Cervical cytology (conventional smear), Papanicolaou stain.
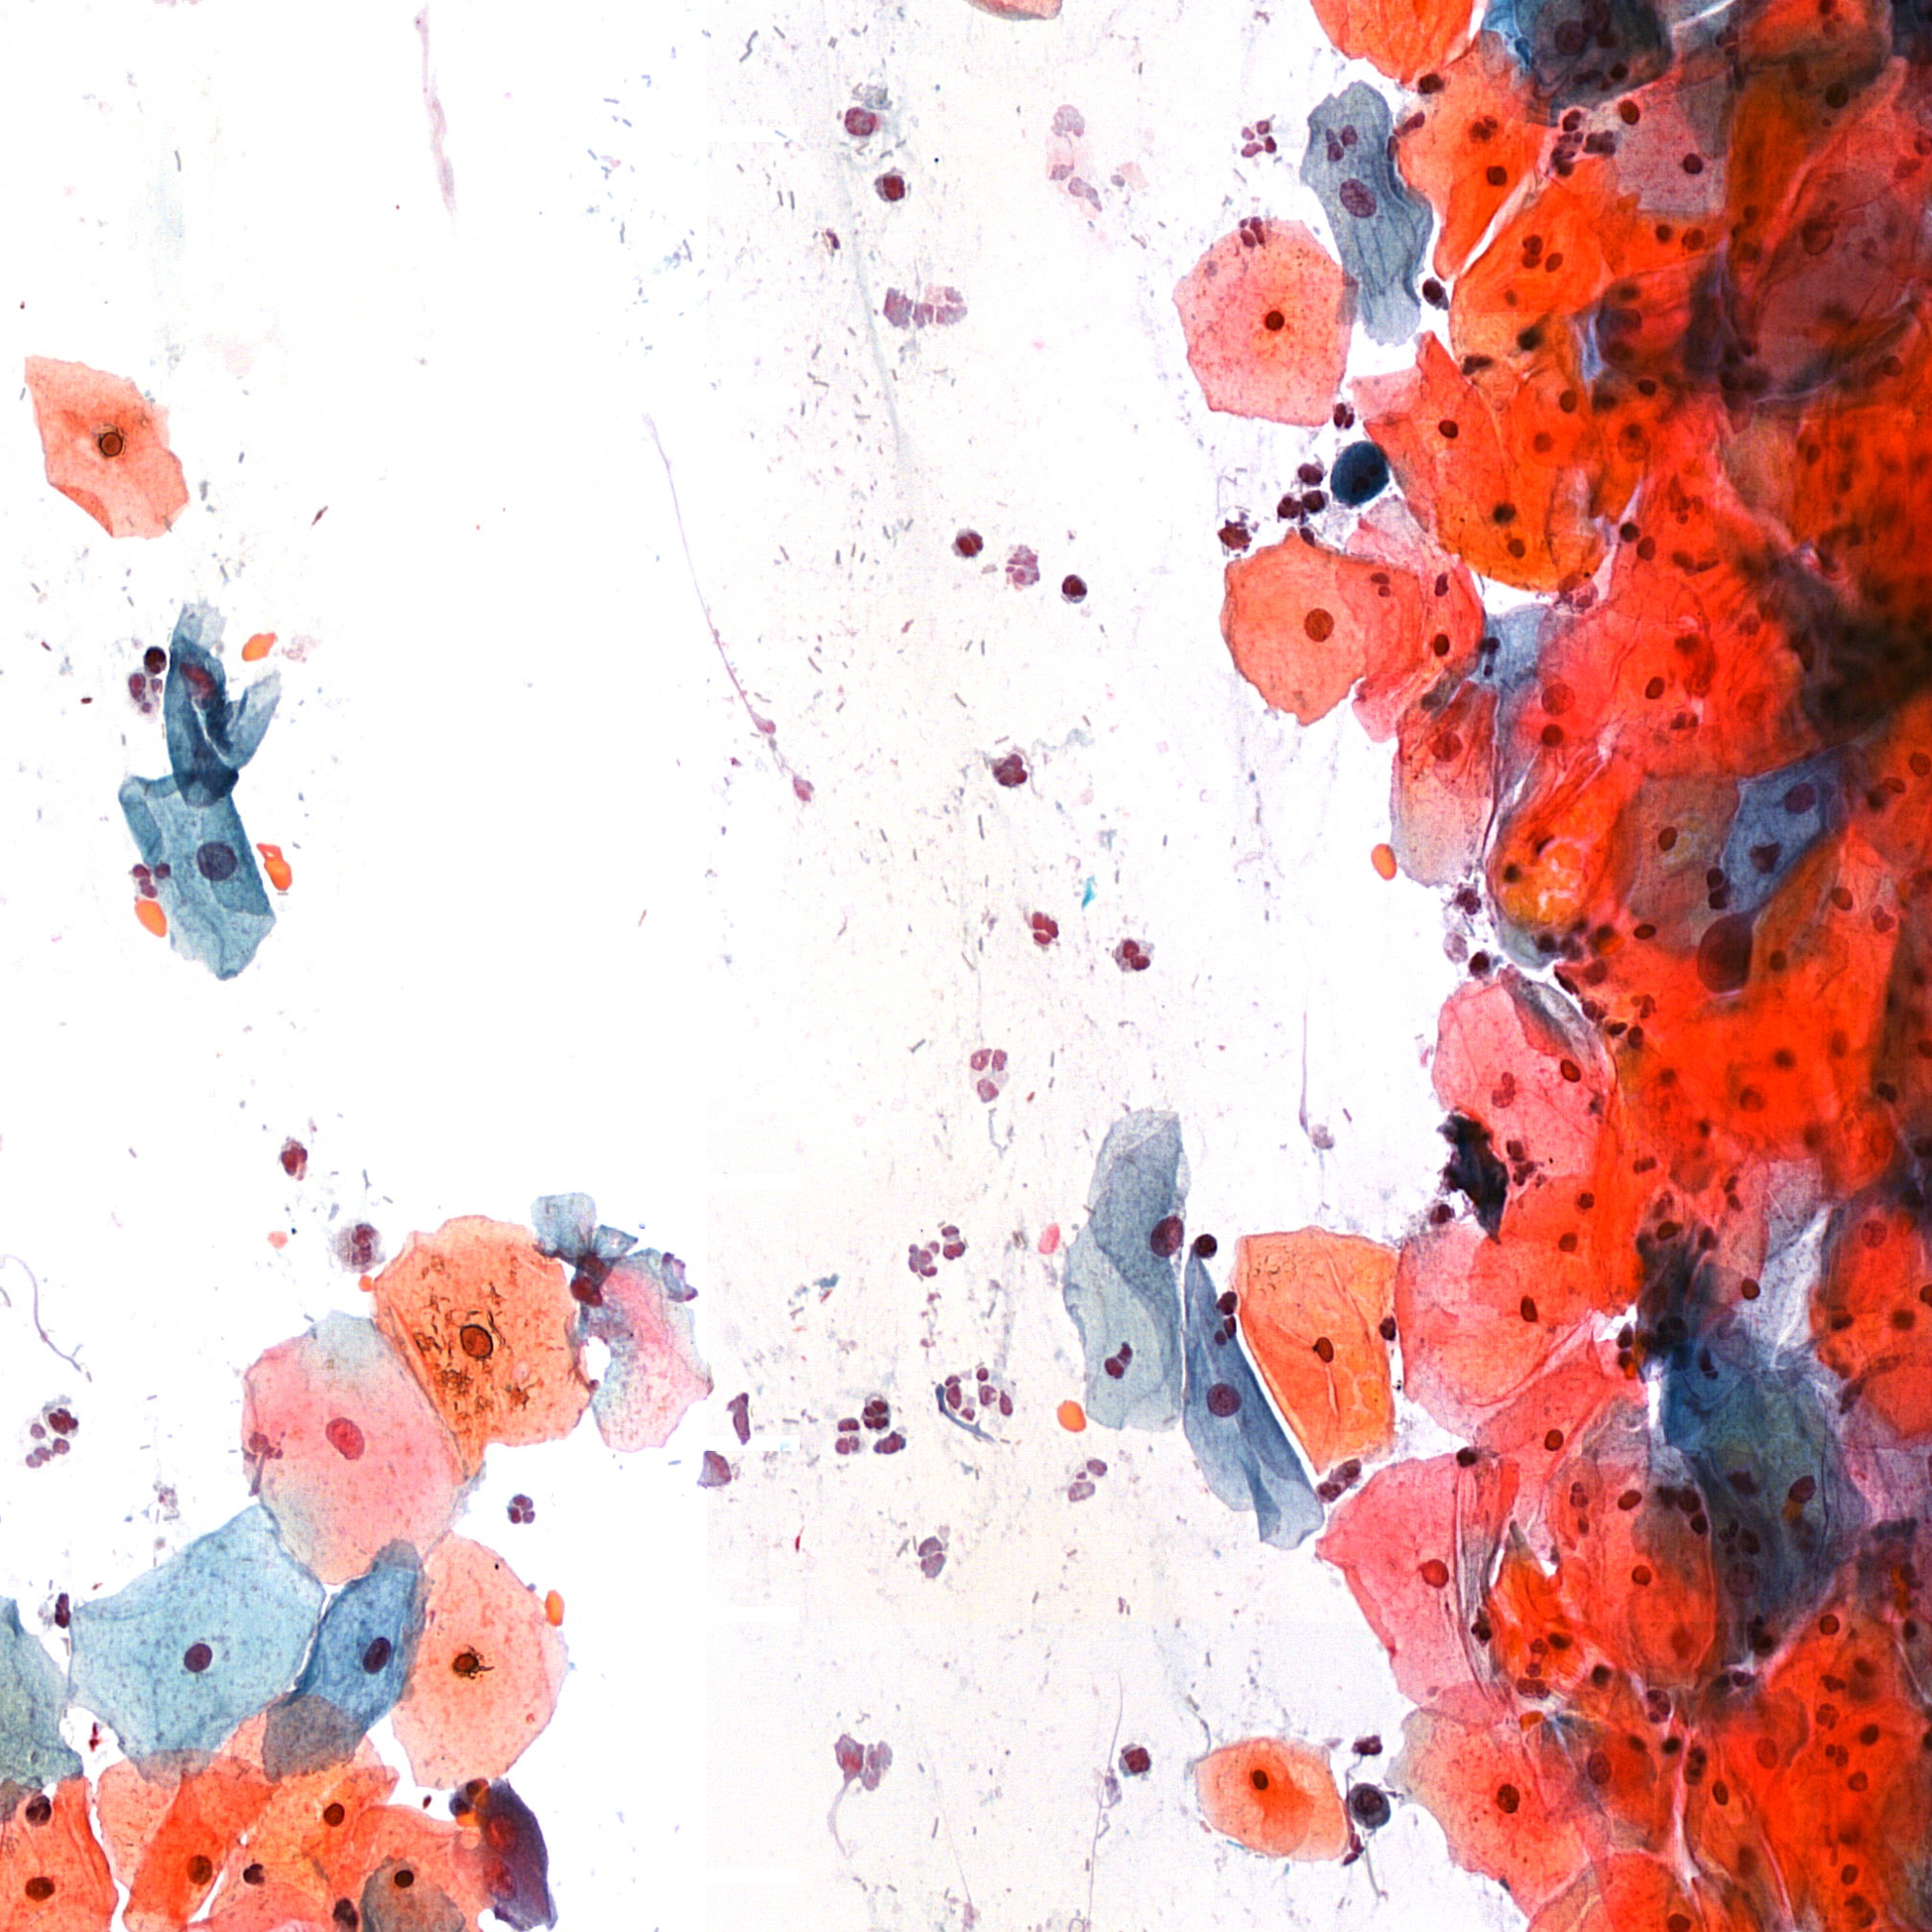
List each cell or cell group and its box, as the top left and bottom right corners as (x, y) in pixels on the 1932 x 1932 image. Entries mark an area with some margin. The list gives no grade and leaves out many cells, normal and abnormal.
1. Abnormal cells (epithelial cell abnormality): (396, 1764), (634, 1932)